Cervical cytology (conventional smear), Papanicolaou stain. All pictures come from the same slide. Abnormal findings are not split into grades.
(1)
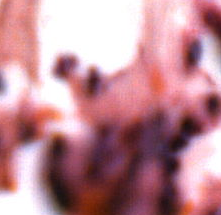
{"screening_result": "not interpretable"}
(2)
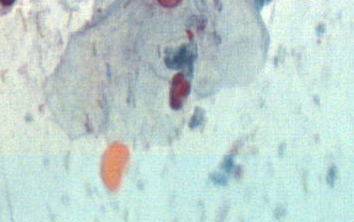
{"screening_result": "not interpretable"}